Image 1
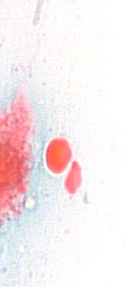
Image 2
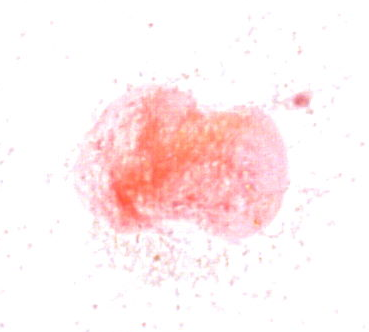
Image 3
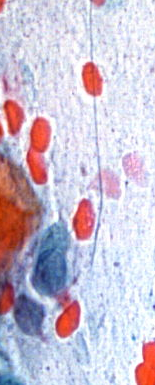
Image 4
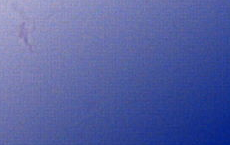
Conventional Pap smear, Papanicolaou stain, scanned with a 20x objective.
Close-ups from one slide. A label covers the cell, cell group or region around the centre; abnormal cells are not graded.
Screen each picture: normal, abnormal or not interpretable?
Image 1: not suitable for evaluation
Image 2: not suitable for evaluation
Image 3: negative for intraepithelial lesion or malignancy (NILM)
Image 4: not suitable for evaluation